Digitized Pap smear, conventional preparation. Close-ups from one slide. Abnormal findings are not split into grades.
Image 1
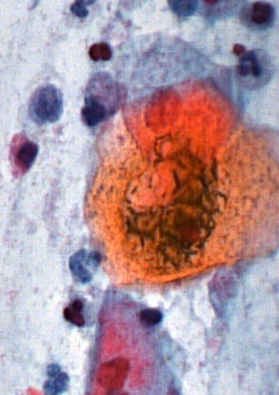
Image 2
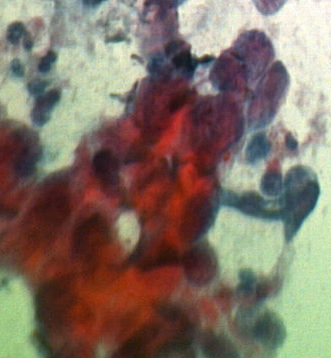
Image 1: unsuitable for assessment
Image 2: abnormal cells (epithelial cell abnormality)